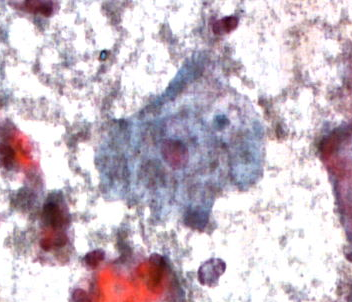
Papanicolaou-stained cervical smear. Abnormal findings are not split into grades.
{"screening_result": "normal cells (NILM)"}